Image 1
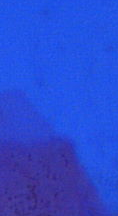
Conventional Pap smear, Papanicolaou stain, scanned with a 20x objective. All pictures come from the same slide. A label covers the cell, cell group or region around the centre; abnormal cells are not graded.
Interpretation: not suitable for evaluation.
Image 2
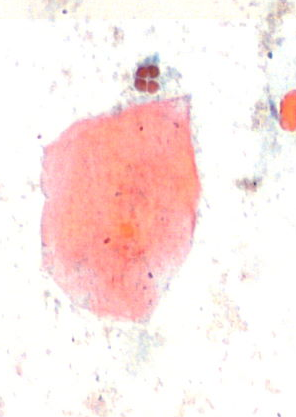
Read as not suitable for evaluation.
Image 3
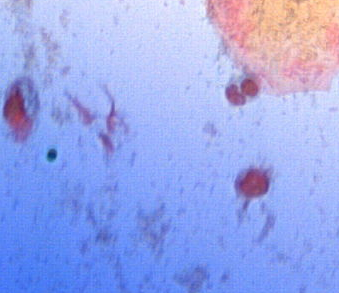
Read as not suitable for evaluation.
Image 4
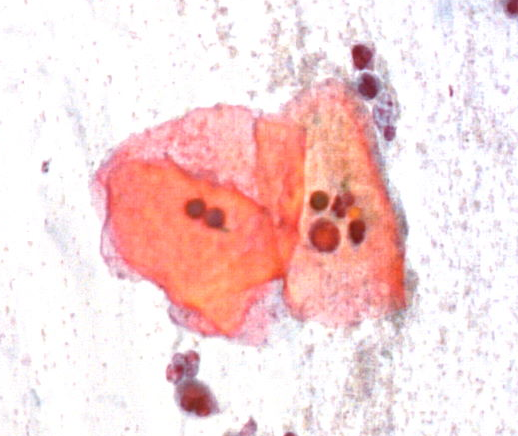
Read as normal cells (NILM).